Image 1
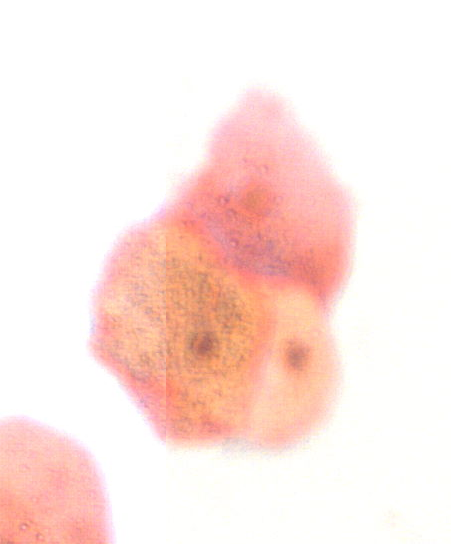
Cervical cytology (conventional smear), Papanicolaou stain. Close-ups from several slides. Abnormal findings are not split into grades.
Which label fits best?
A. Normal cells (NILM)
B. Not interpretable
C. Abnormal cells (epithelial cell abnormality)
B. Not interpretable
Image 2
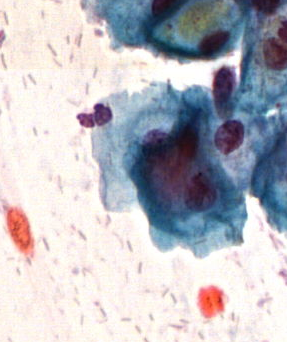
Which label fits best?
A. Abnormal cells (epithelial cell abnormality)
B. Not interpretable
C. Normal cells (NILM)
A. Abnormal cells (epithelial cell abnormality)